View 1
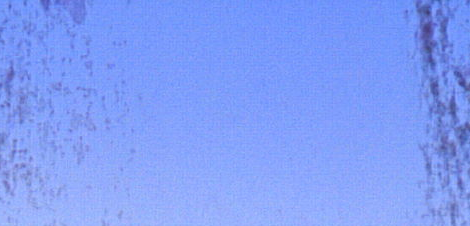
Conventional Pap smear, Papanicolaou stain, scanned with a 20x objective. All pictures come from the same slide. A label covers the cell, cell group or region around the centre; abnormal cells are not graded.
Read as unsuitable for assessment.
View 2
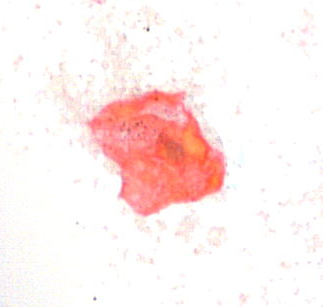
Classified as unsuitable for assessment.
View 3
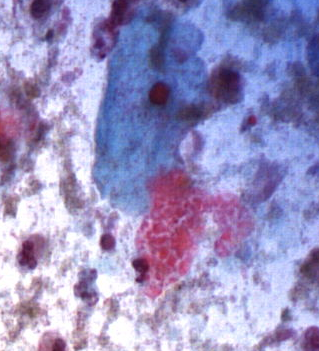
Seen here: negative for intraepithelial lesion or malignancy (NILM).
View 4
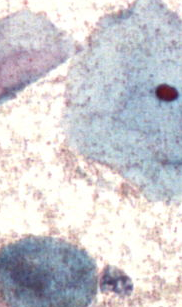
Unsuitable for assessment.
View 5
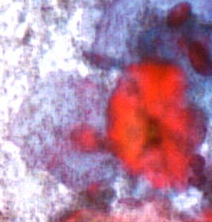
Unsuitable for assessment.
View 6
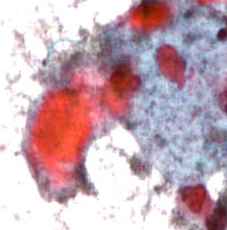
Unsuitable for assessment.